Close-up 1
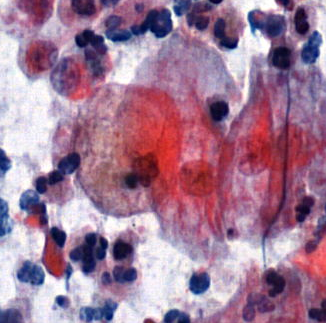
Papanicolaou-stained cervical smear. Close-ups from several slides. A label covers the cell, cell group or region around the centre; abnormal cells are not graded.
Seen here: epithelial cell abnormality.
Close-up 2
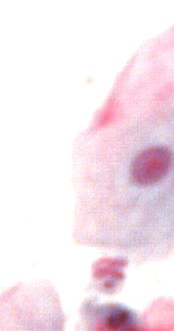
Seen here: not suitable for evaluation.
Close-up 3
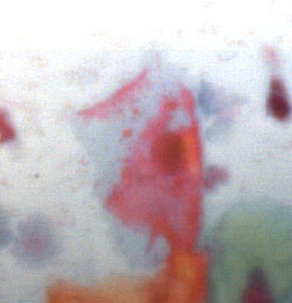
Not suitable for evaluation.
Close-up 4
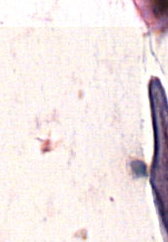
Read as not suitable for evaluation.
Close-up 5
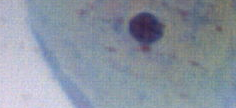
Seen here: not suitable for evaluation.